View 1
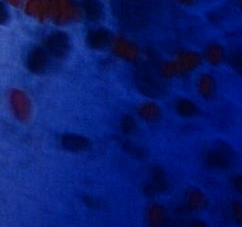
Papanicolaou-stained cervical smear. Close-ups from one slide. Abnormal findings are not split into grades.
Classified as not interpretable.
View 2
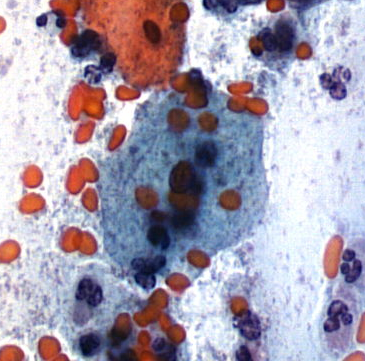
Read as normal, NILM.
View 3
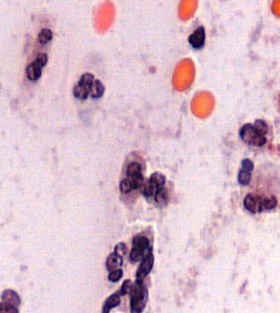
Read as not interpretable.
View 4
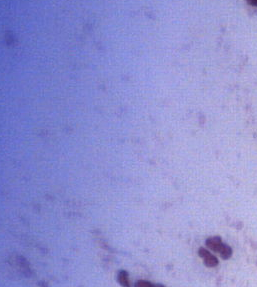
Interpretation: not interpretable.
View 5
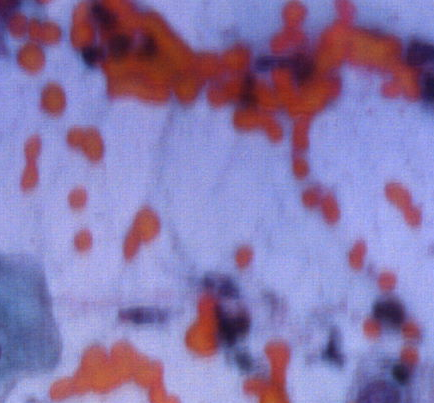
Interpretation: not interpretable.